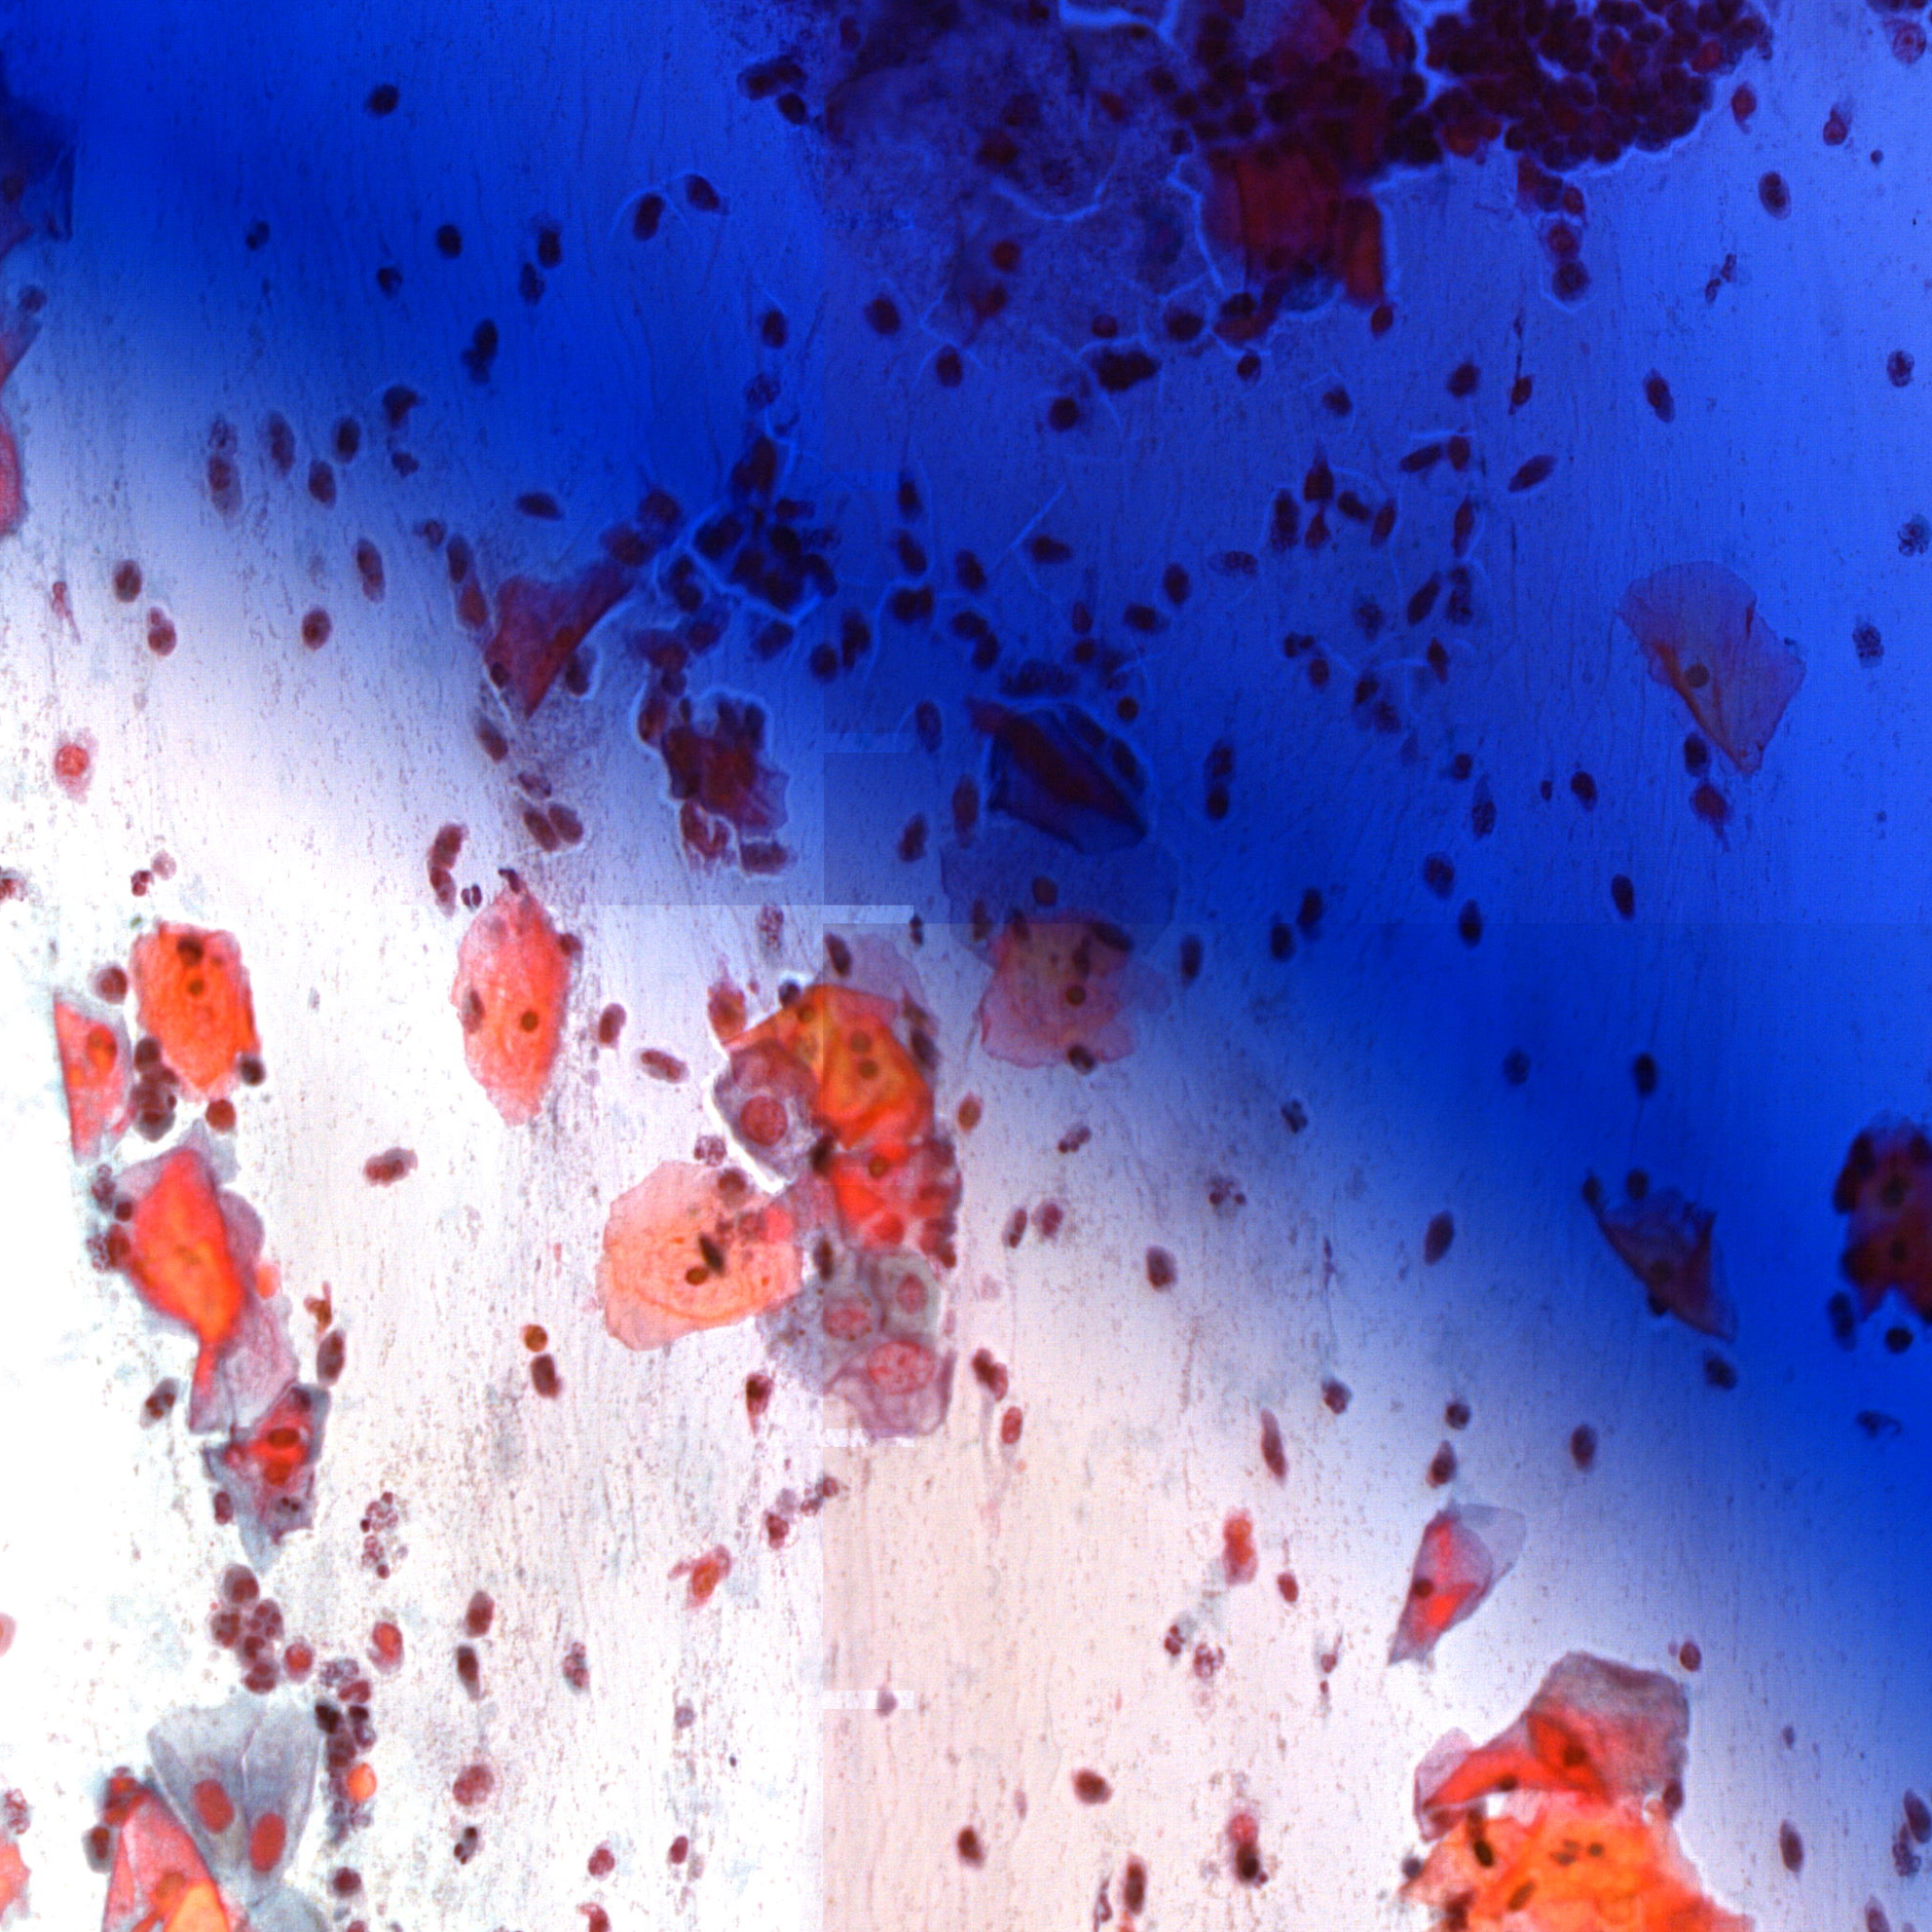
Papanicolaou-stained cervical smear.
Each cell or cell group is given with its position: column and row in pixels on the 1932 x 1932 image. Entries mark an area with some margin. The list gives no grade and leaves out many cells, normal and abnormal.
- column 518, row 1009: negative for intraepithelial lesion or malignancy (NILM)
- column 197, row 1015: negative for intraepithelial lesion or malignancy (NILM)
- column 168, row 1887: negative for intraepithelial lesion or malignancy (NILM)